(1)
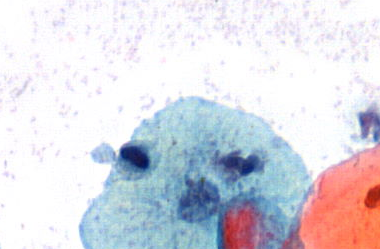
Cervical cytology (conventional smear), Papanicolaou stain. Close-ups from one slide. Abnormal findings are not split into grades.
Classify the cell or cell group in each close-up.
Classified as normal cells (NILM).
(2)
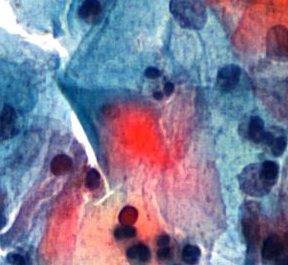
Interpretation: normal cells (NILM).
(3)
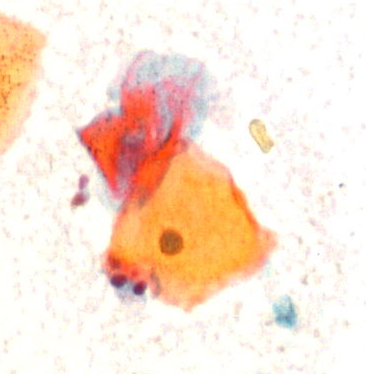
Classified as normal cells (NILM).
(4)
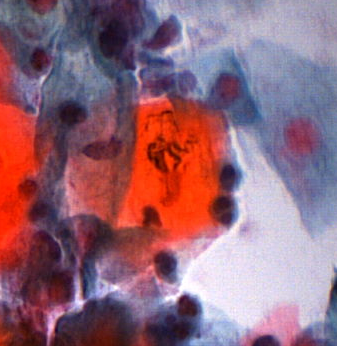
Seen here: normal cells (NILM).
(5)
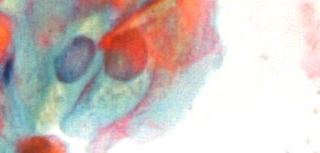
Interpretation: epithelial cell abnormality.
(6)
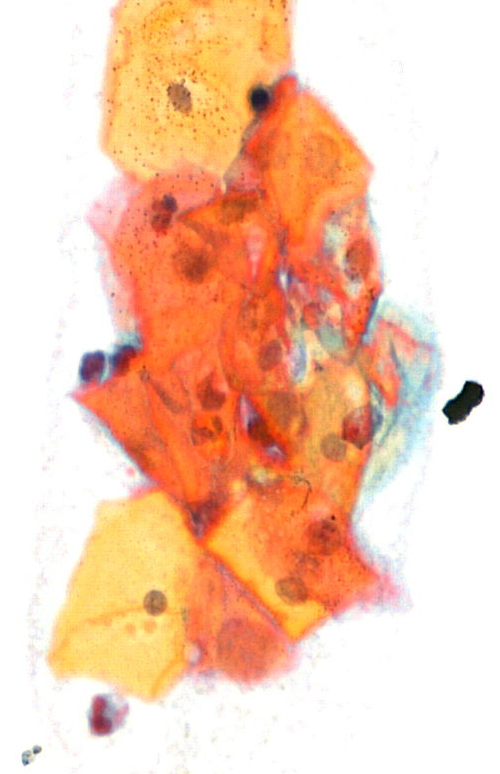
Read as normal cells (NILM).